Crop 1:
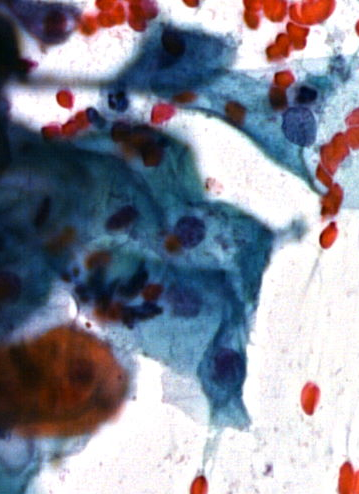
Digitized Pap smear, conventional preparation.
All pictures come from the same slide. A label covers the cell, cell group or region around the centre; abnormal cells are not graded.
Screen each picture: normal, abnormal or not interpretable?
Normal cells (NILM).
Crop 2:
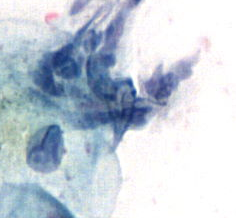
Interpretation: normal cells (NILM).
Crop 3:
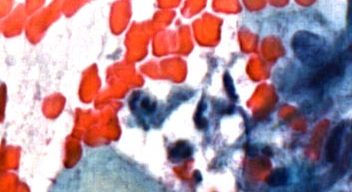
Read as abnormal cells (epithelial cell abnormality).
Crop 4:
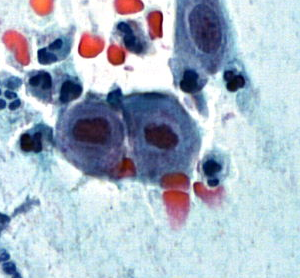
Classified as abnormal cells (epithelial cell abnormality).
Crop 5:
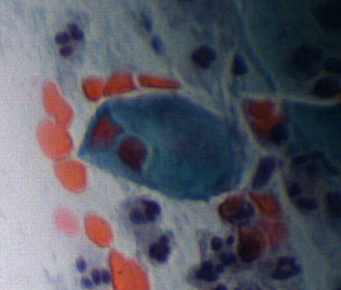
Classified as normal cells (NILM).